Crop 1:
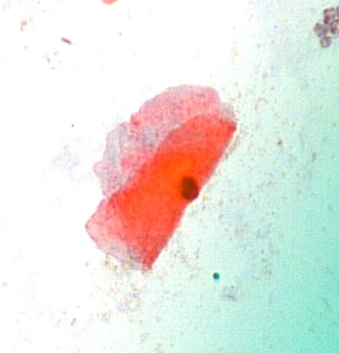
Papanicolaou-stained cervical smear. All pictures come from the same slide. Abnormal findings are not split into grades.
{"screening_result": "normal cells (NILM)"}
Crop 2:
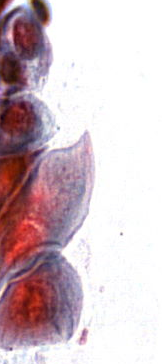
{"screening_result": "abnormal cells (epithelial cell abnormality)"}
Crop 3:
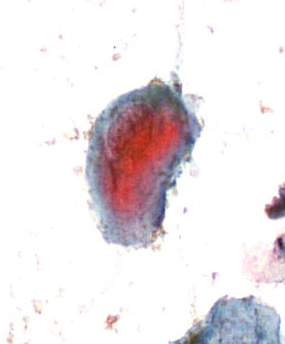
{"screening_result": "abnormal cells (epithelial cell abnormality)"}
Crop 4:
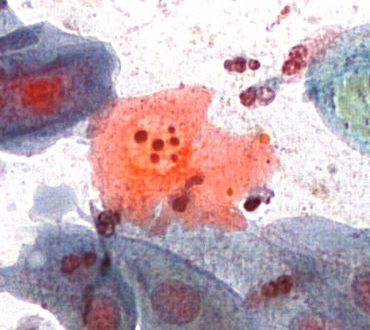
{"screening_result": "abnormal cells (epithelial cell abnormality)"}
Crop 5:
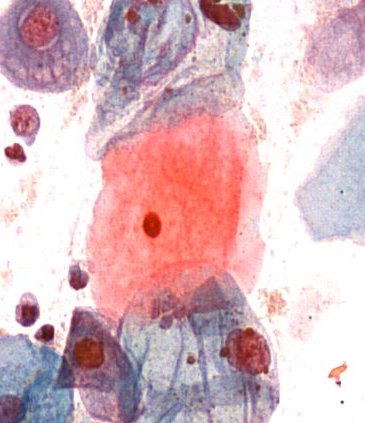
{"screening_result": "abnormal cells (epithelial cell abnormality)"}